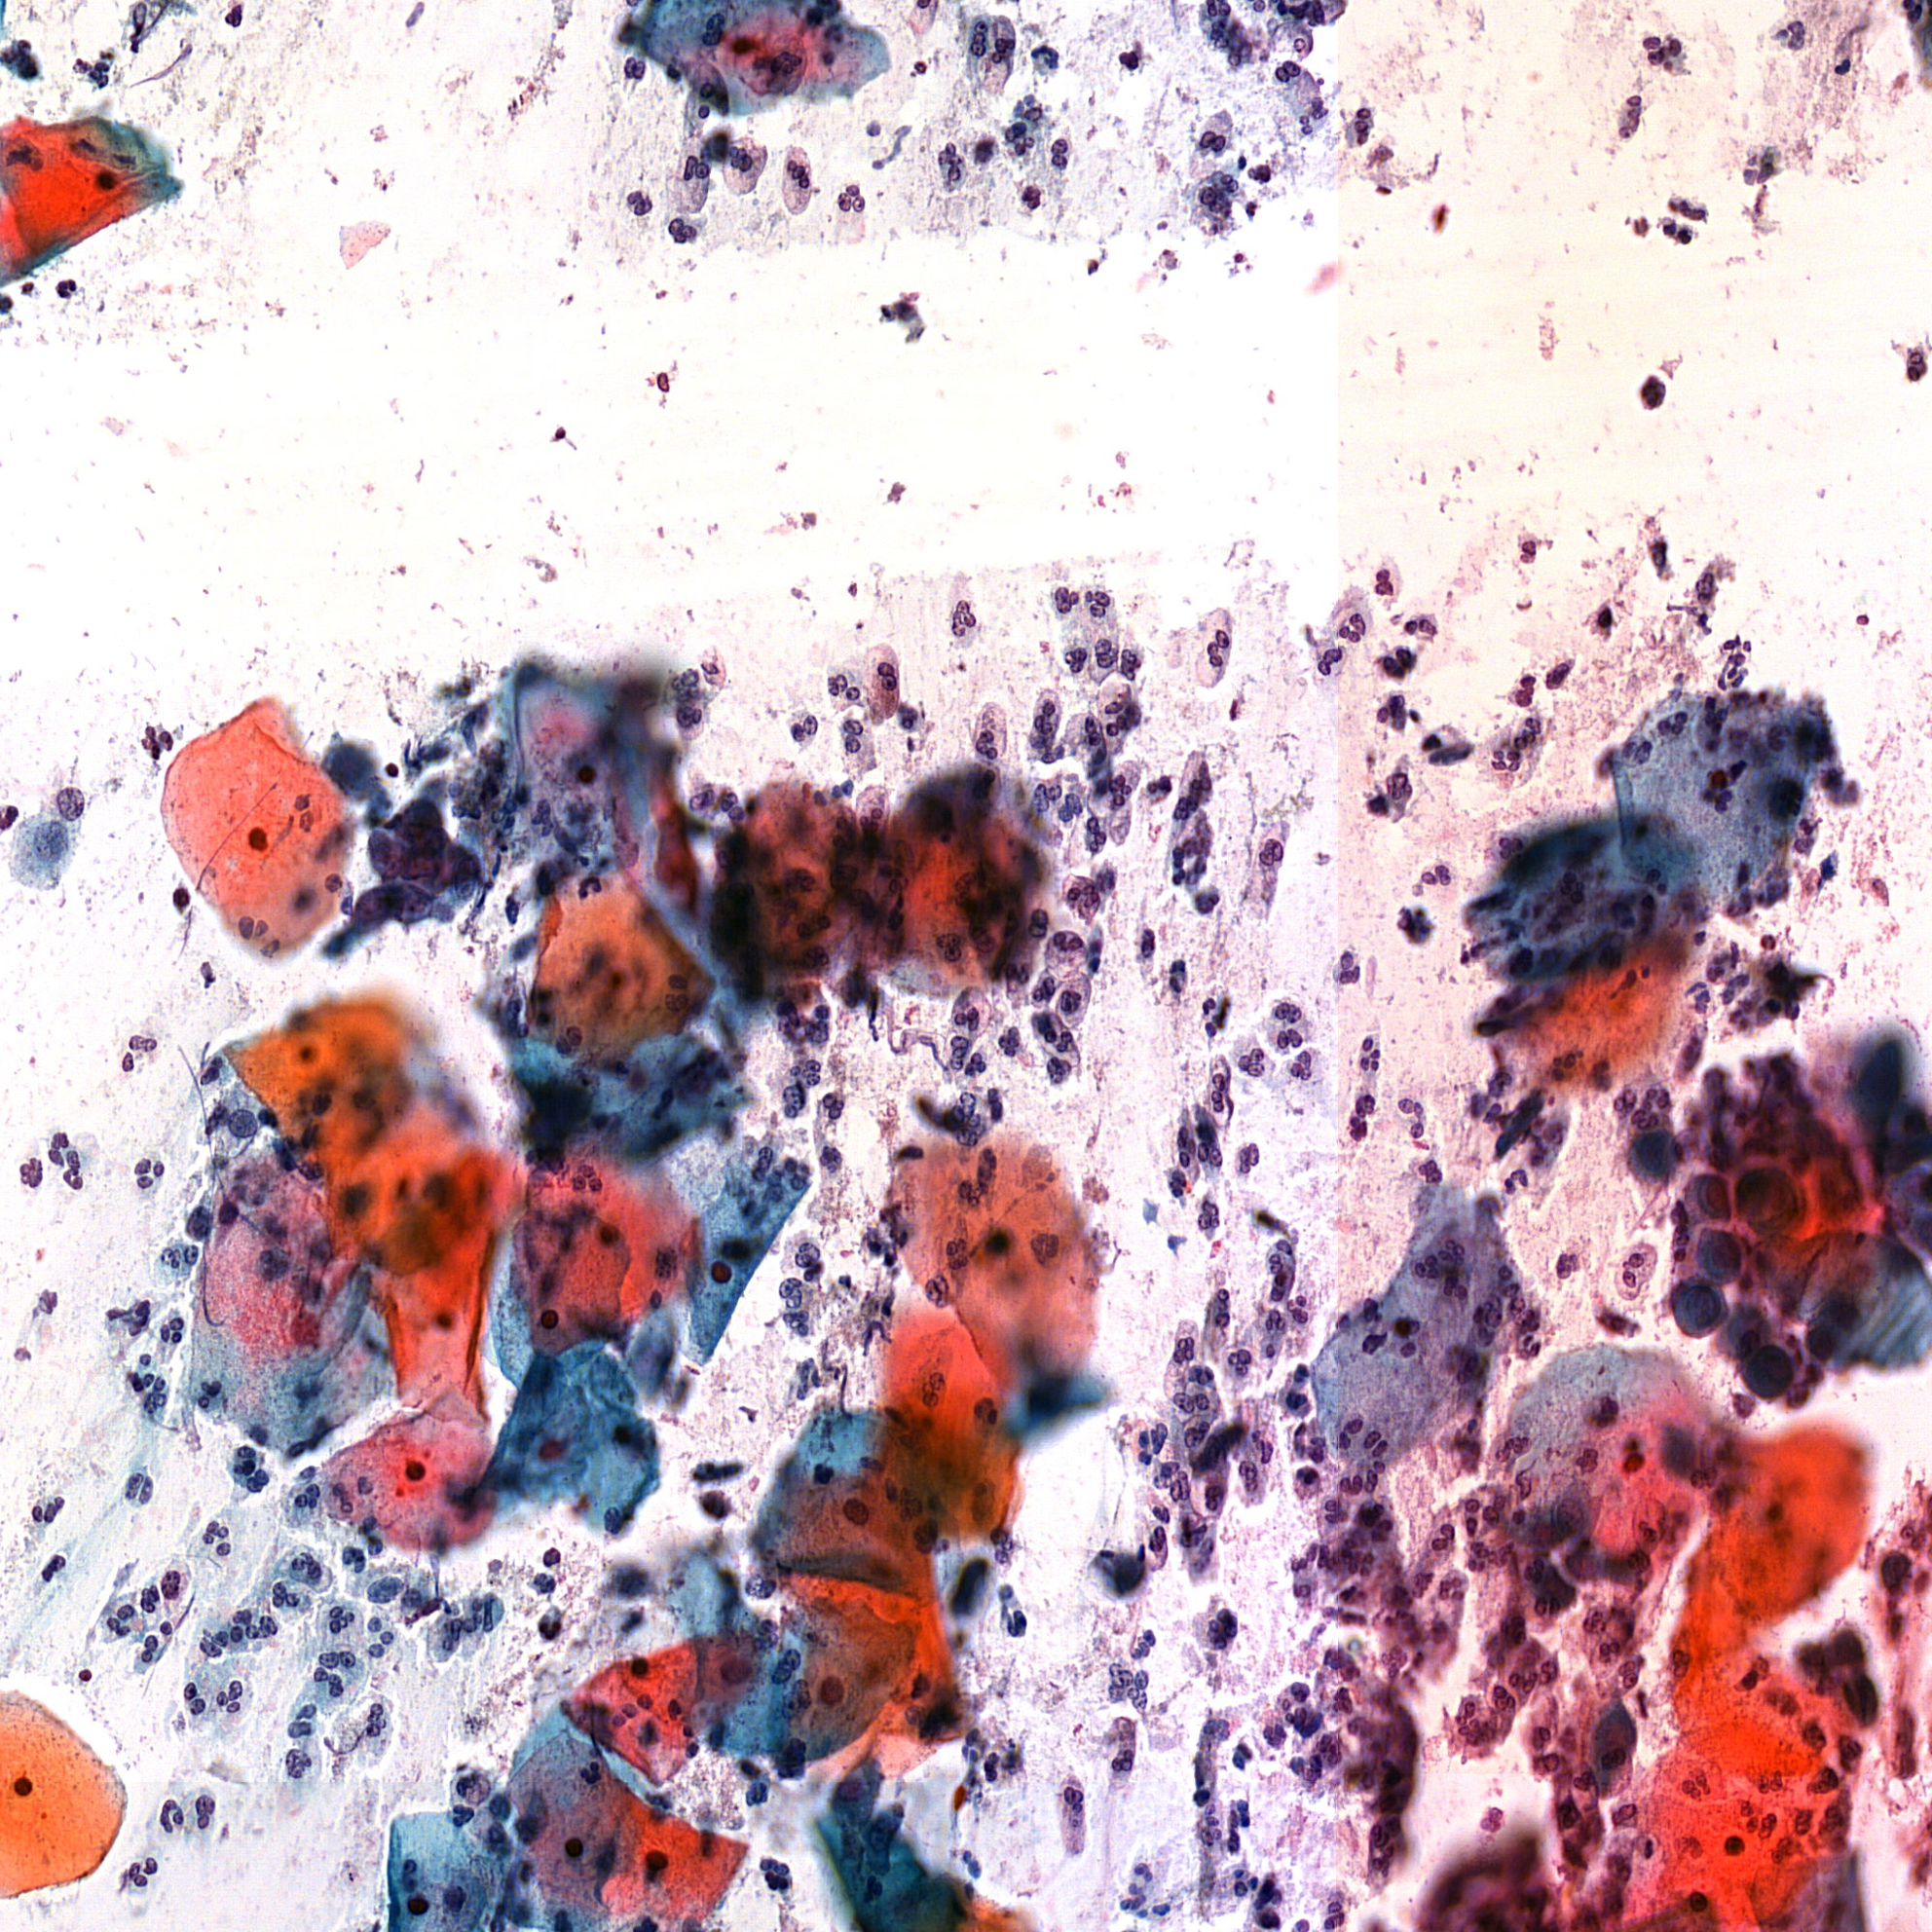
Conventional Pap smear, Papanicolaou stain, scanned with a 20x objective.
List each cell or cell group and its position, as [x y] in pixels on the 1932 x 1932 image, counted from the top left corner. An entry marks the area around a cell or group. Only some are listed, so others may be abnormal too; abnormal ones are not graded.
Normal cells (NILM) at [77 180]
Not interpretable at [1921 1331]
Normal cells (NILM) at [1365 1381]
Normal cells (NILM) at [664 1867]
Not interpretable at [446 1879]